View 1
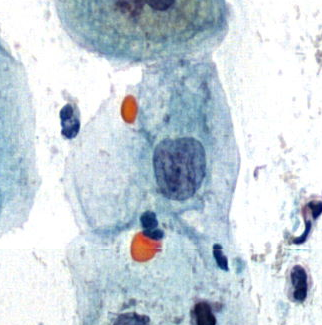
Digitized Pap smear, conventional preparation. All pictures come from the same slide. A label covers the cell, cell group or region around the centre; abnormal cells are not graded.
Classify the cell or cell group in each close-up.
Seen here: epithelial cell abnormality.
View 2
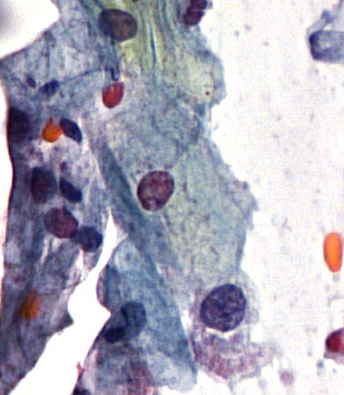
Classified as normal, NILM.
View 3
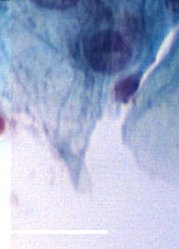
Normal, NILM.
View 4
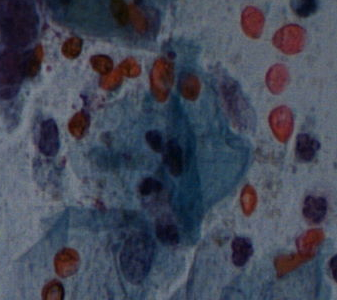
Normal, NILM.
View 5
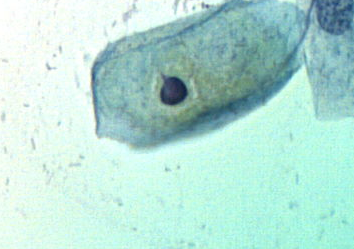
Read as normal, NILM.
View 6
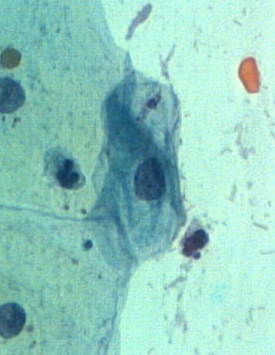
Read as normal, NILM.
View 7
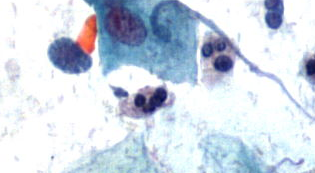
Normal, NILM.
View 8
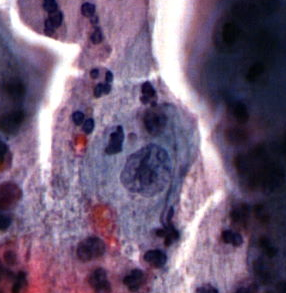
Seen here: epithelial cell abnormality.